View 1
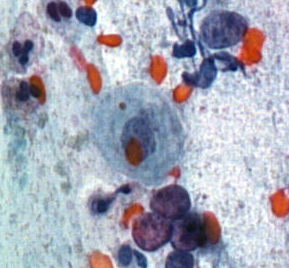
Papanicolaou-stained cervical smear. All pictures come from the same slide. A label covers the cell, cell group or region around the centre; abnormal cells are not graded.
{"screening_result": "normal cells (NILM)"}
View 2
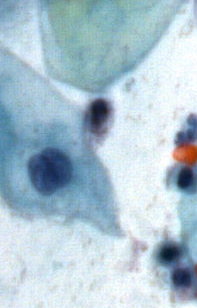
{"screening_result": "normal cells (NILM)"}
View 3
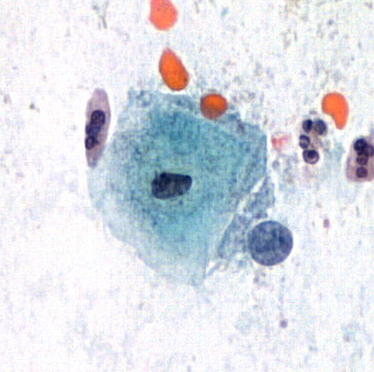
{"screening_result": "normal cells (NILM)"}
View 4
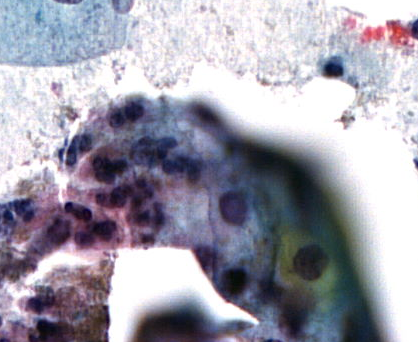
{"screening_result": "normal cells (NILM)"}
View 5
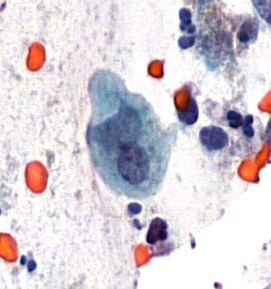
{"screening_result": "normal cells (NILM)"}
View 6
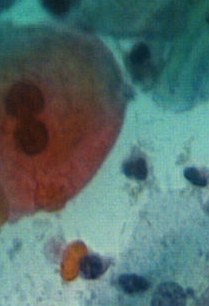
{"screening_result": "abnormal cells (epithelial cell abnormality)"}